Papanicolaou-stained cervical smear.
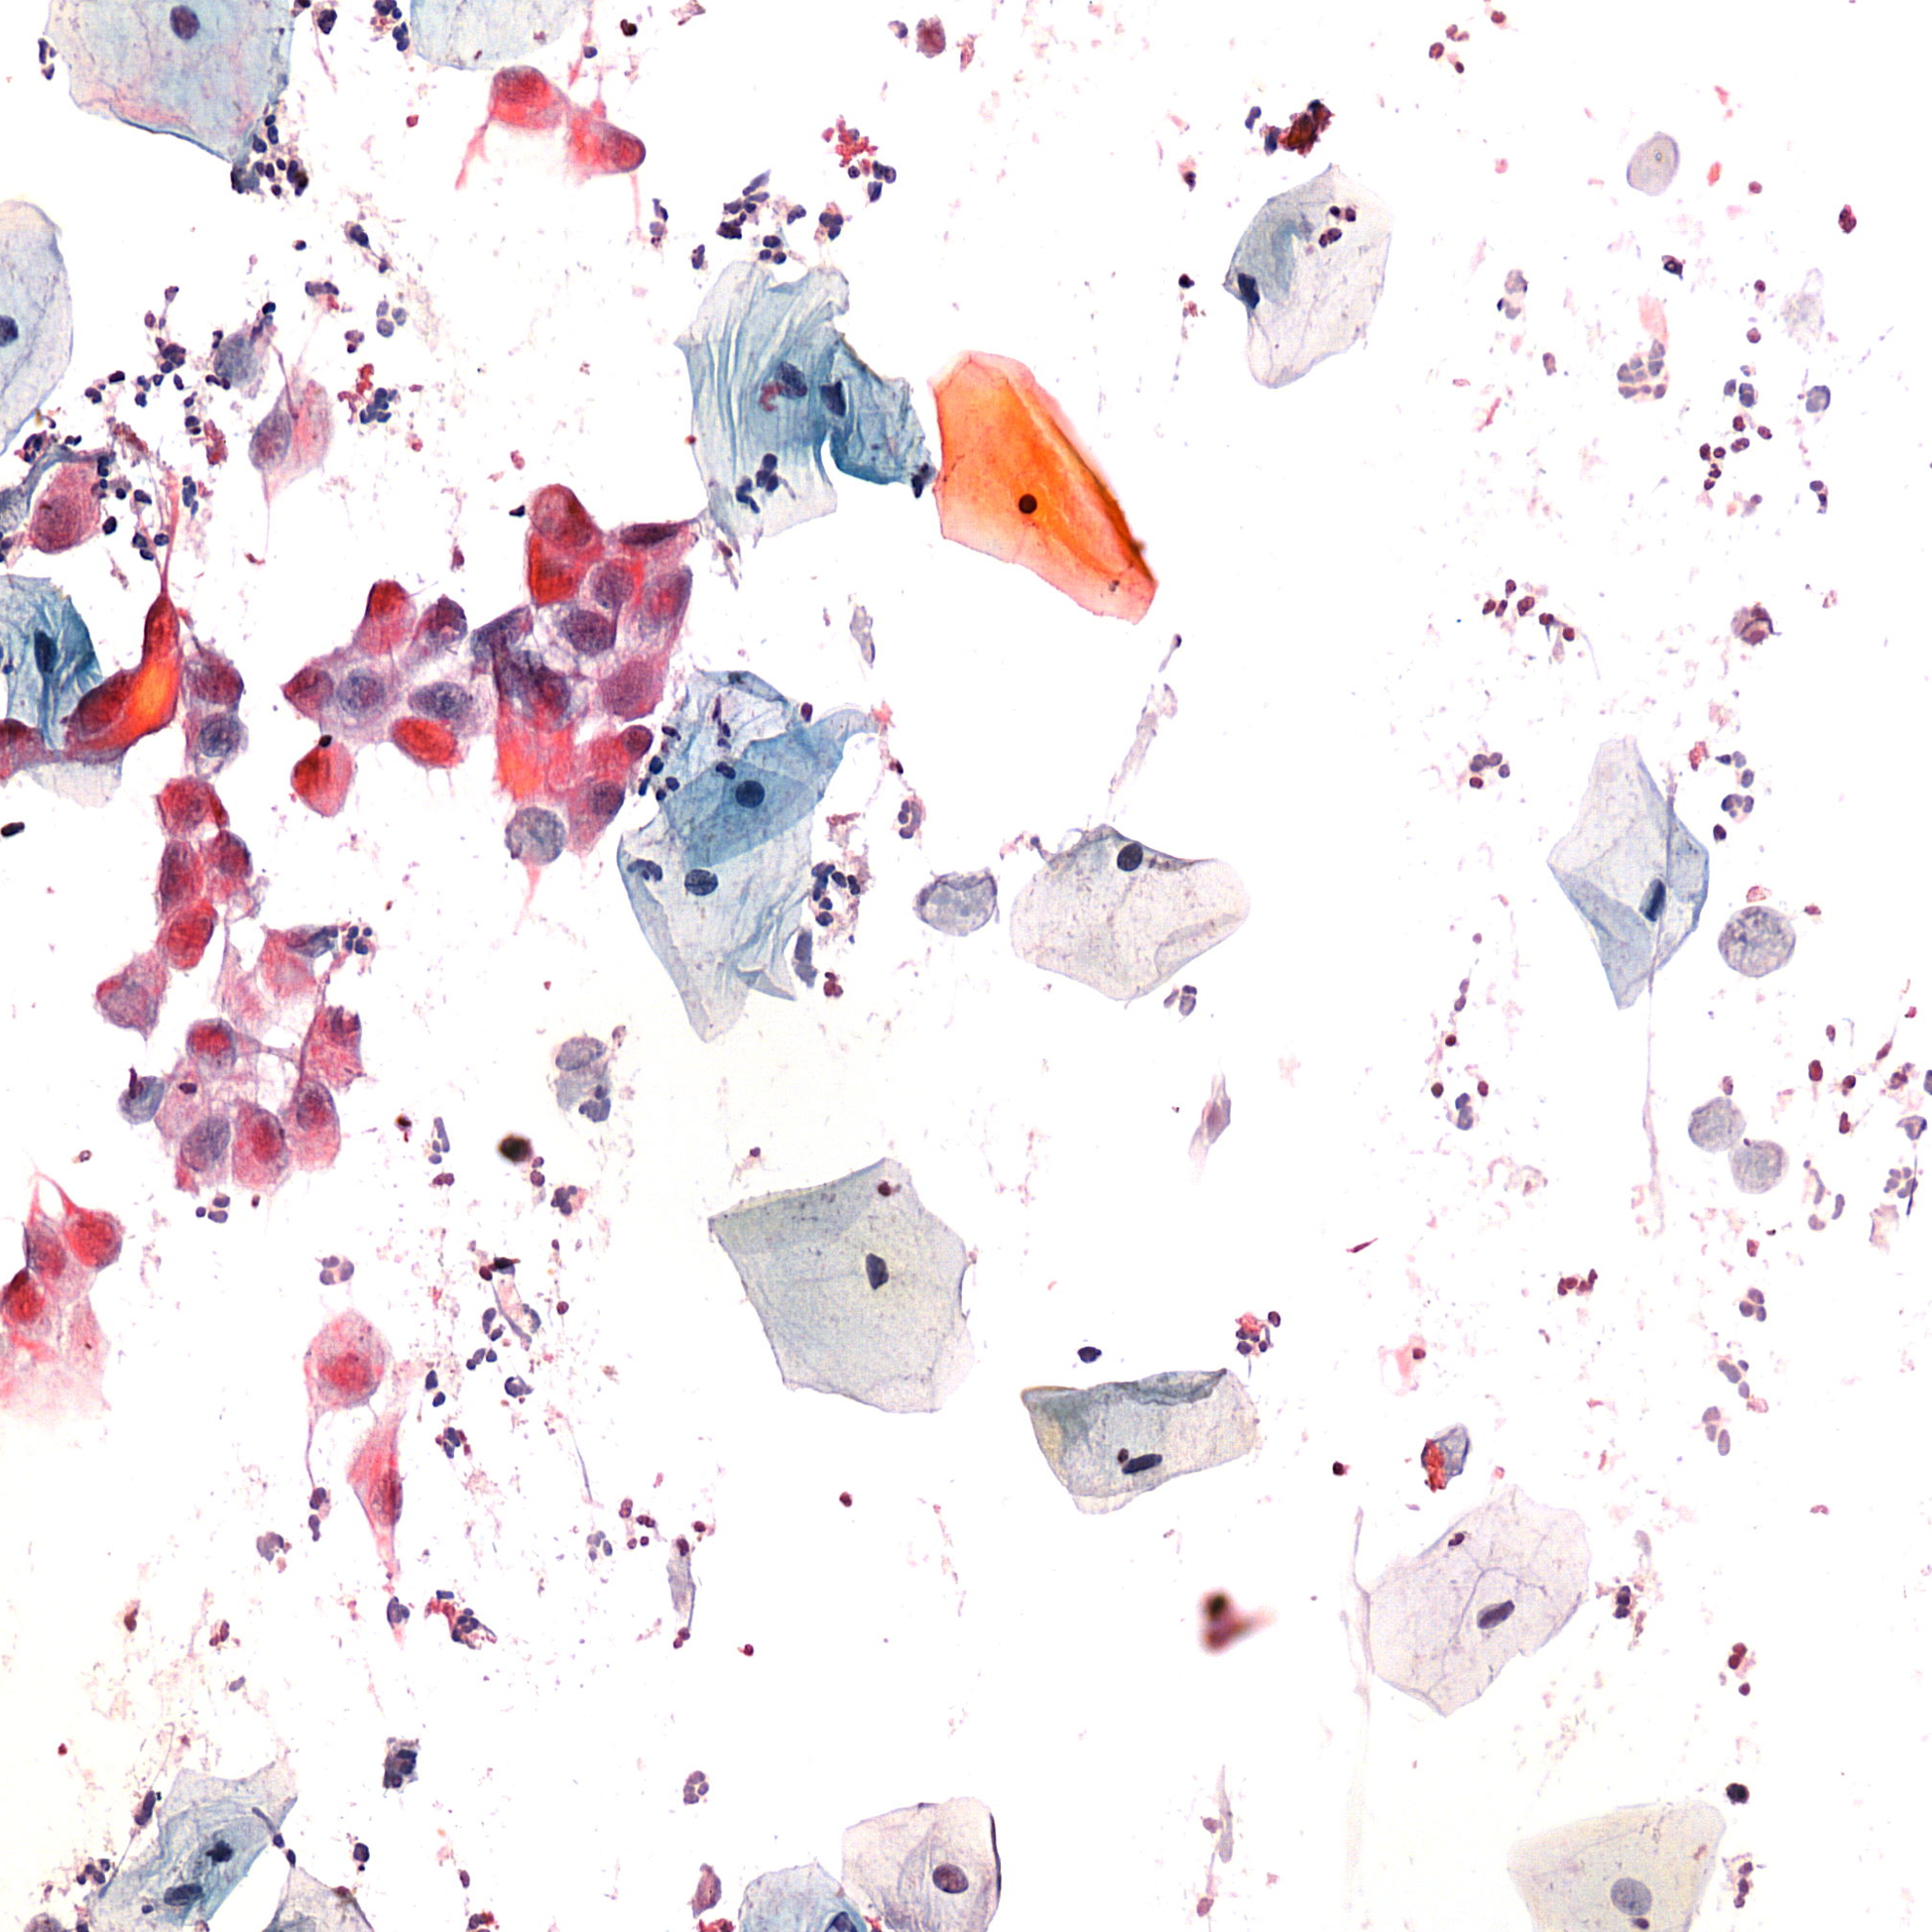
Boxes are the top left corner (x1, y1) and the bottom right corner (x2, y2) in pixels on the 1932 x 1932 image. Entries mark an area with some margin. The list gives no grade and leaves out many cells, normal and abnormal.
1. Abnormal epithelial cells: x1=0, y1=366, x2=203, y2=629
2. Abnormal epithelial cells: x1=449, y1=439, x2=768, y2=706
3. Abnormal epithelial cells: x1=215, y1=557, x2=503, y2=824
4. Abnormal epithelial cells: x1=394, y1=568, x2=743, y2=949
5. Abnormal epithelial cells: x1=62, y1=734, x2=344, y2=1040